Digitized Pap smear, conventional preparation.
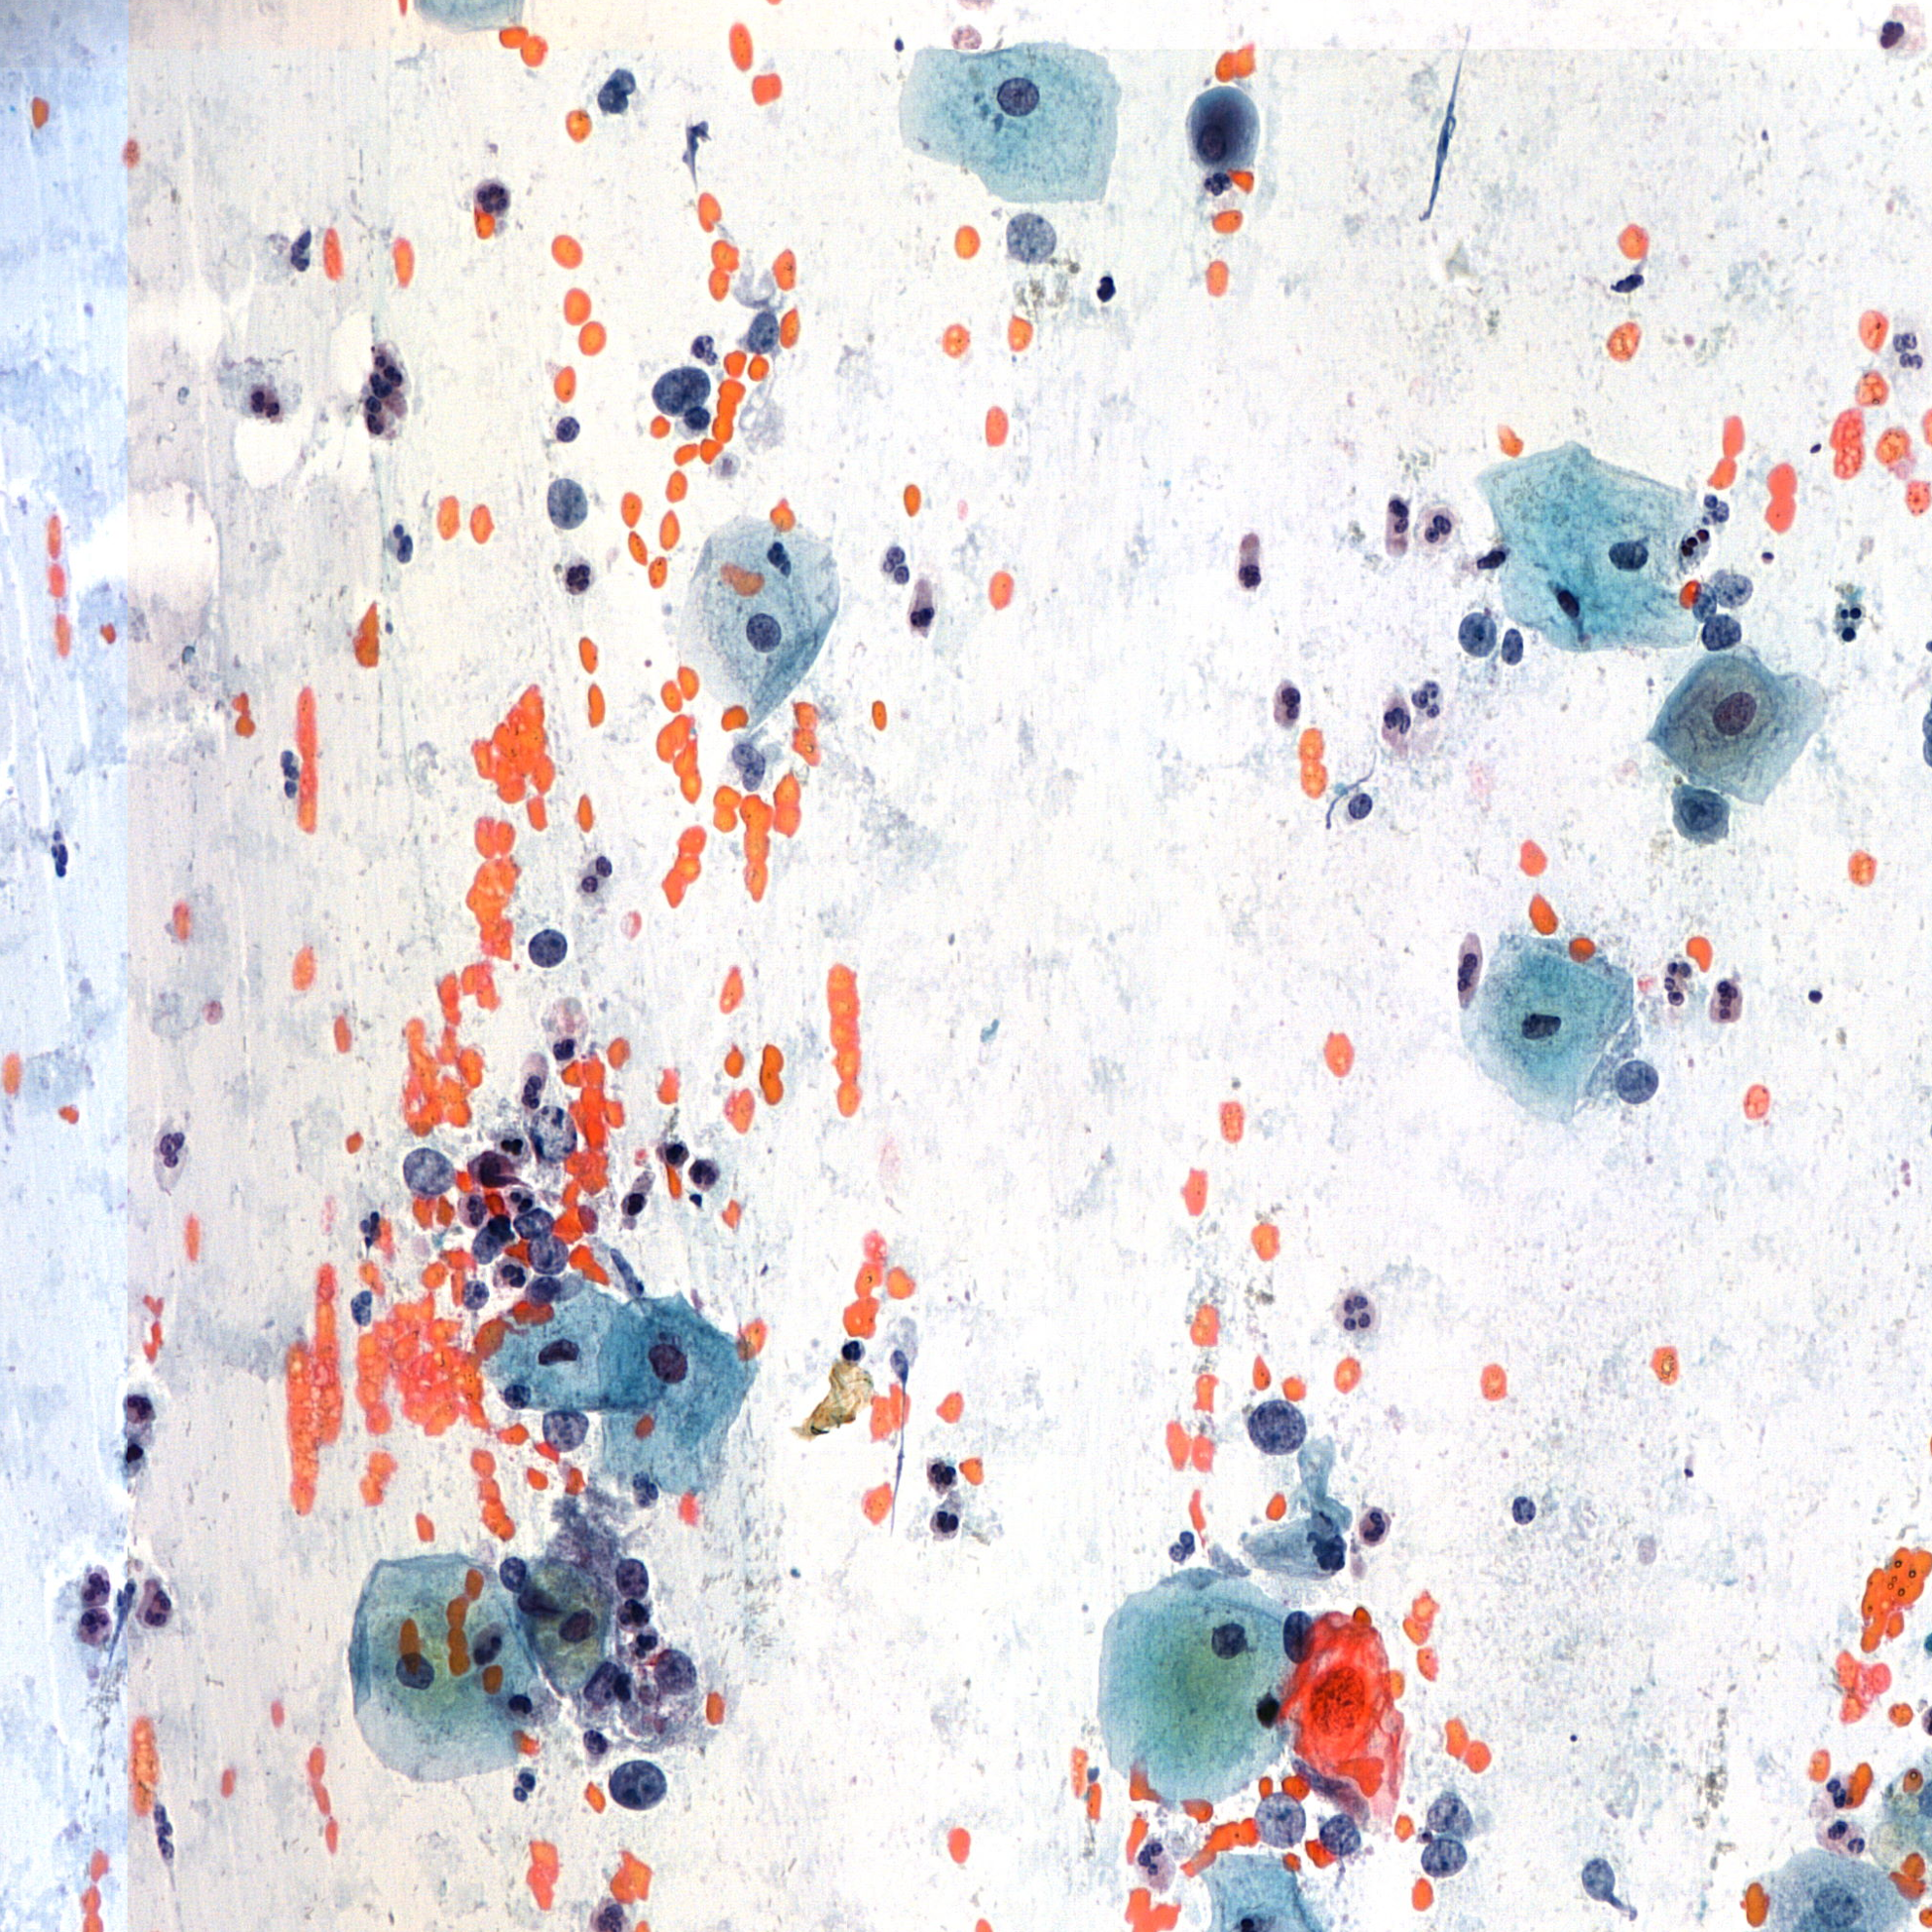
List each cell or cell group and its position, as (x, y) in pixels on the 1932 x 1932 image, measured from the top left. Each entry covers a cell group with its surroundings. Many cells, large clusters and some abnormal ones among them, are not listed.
Normal, NILM: (1012, 151); (1590, 545); (777, 593); (1736, 738); (1556, 1026); (1853, 1898)